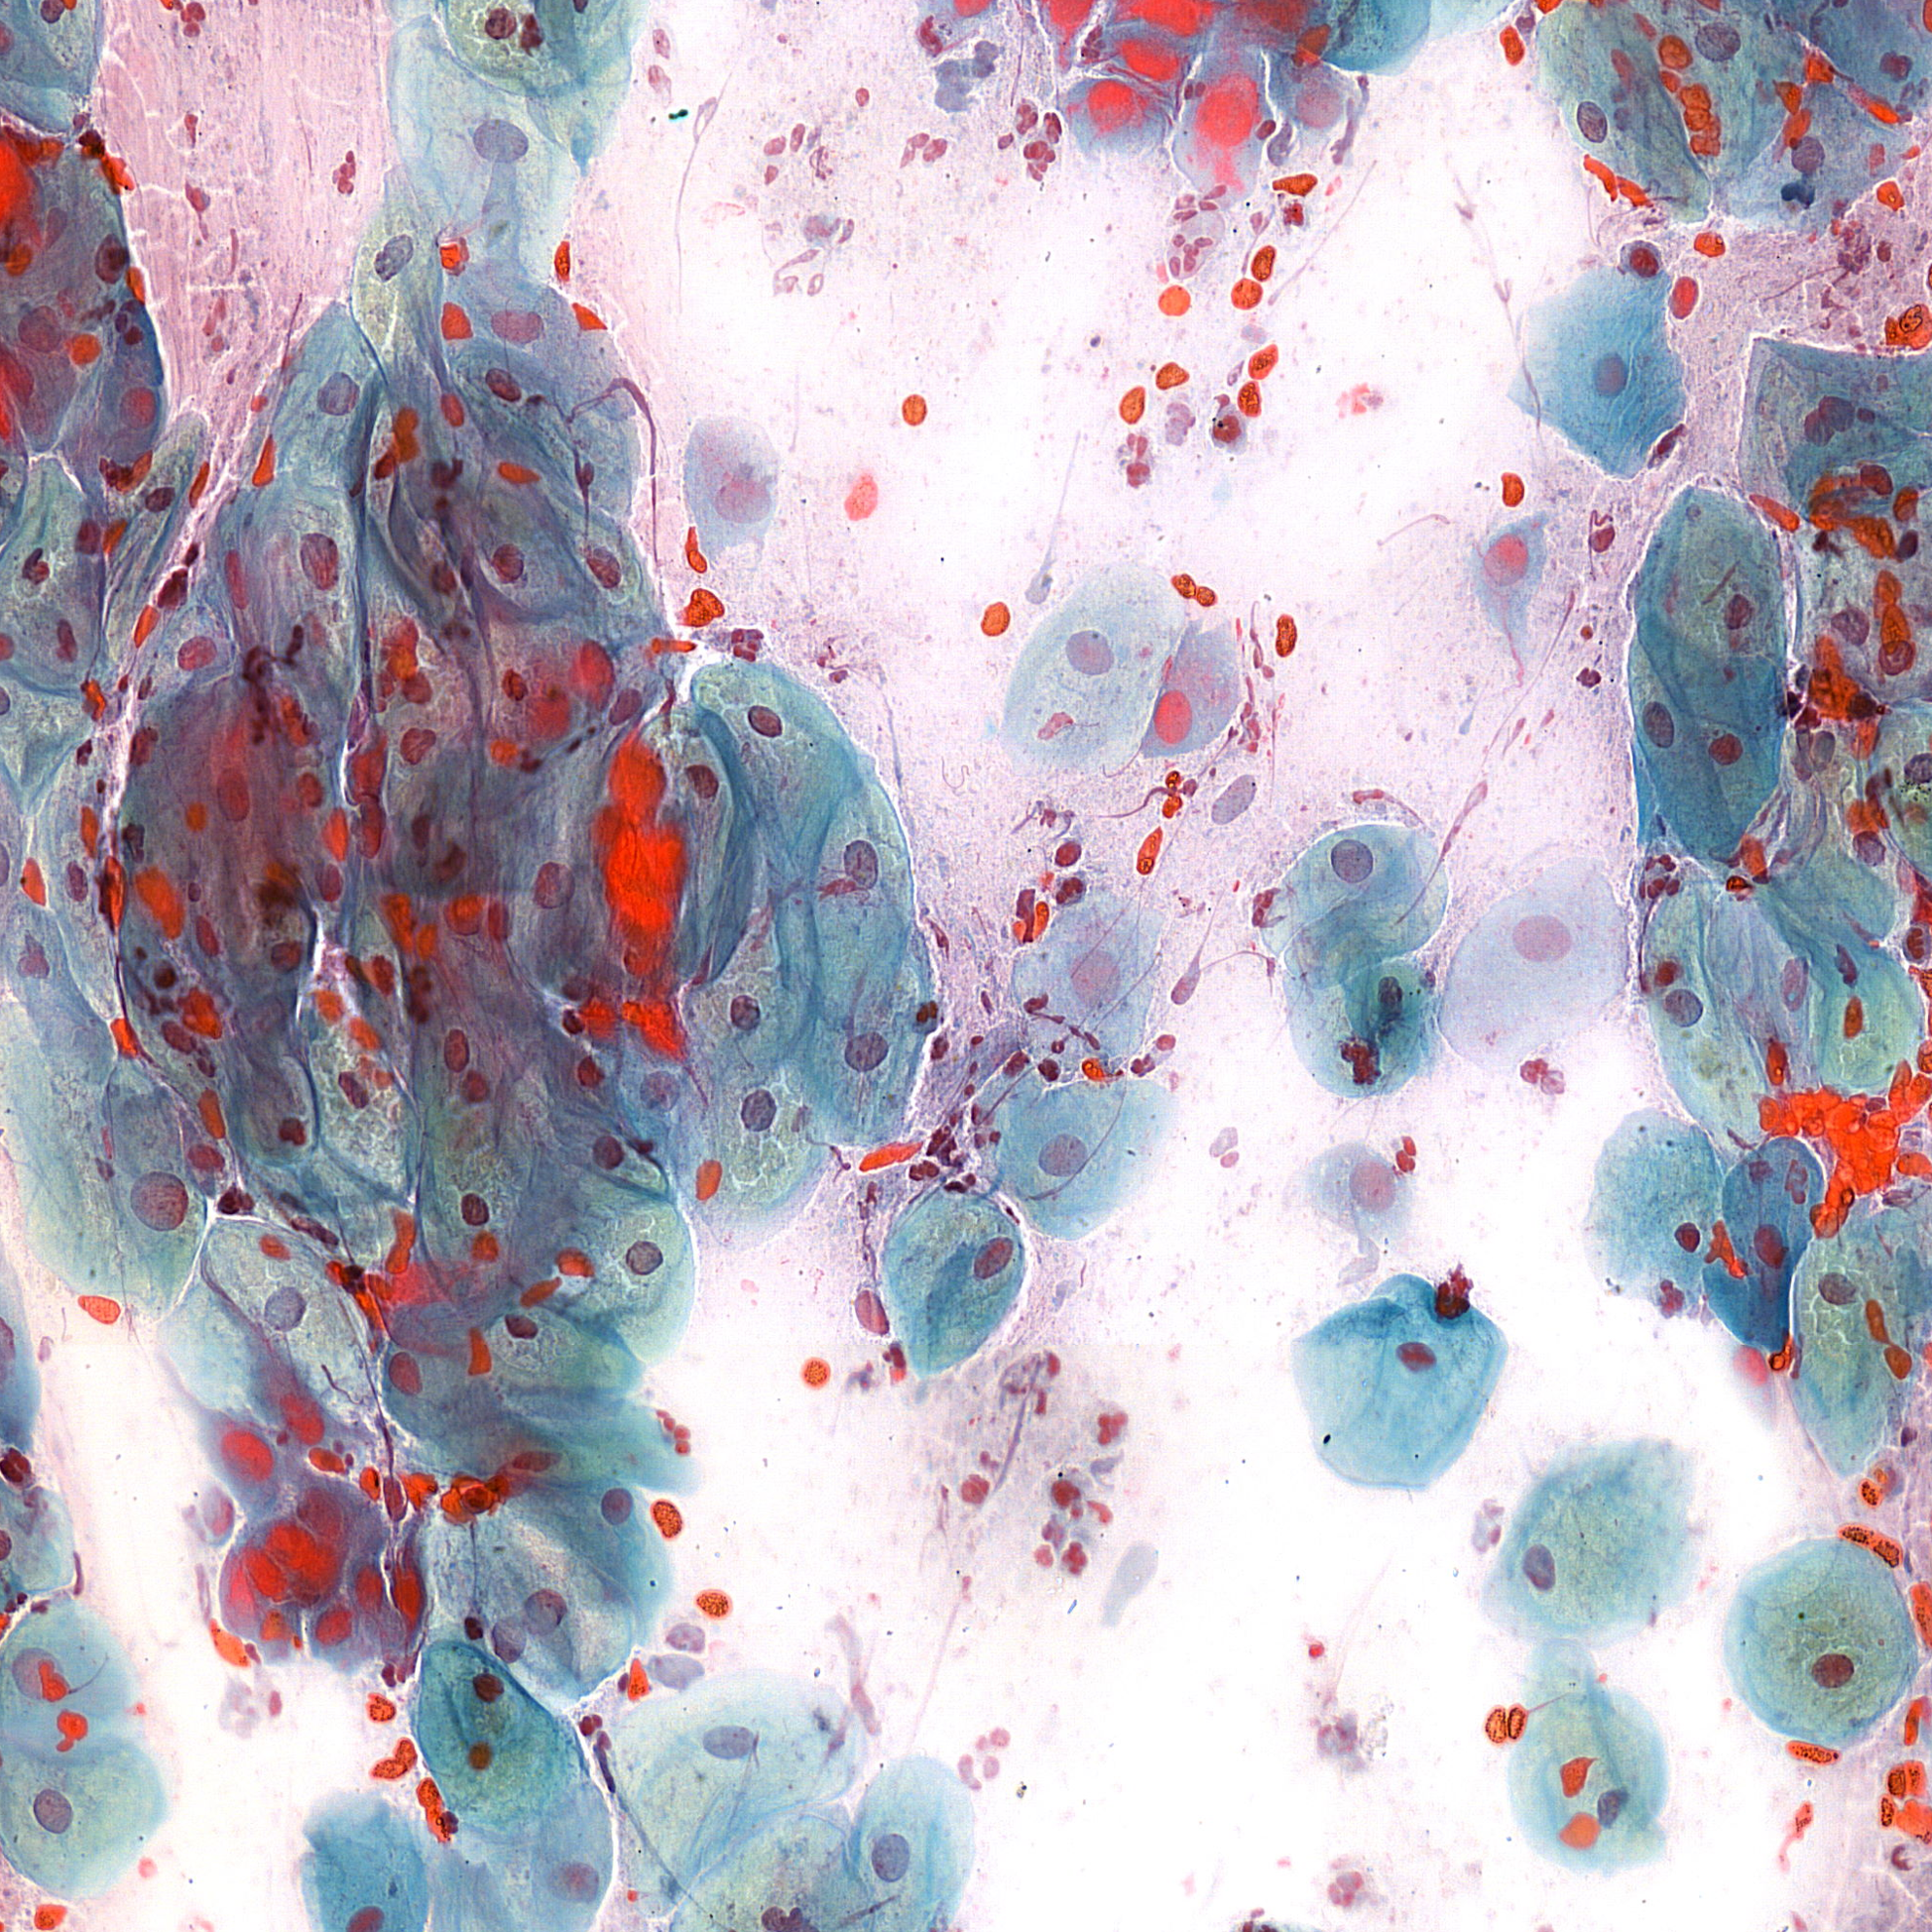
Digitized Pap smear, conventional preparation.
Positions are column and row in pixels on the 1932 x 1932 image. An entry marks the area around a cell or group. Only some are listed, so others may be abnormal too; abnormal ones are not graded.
- column 1605, row 369: normal cells (NILM)
- column 1061, row 1154: epithelial cell abnormality
- column 1391, row 1386: normal cells (NILM)
- column 1801, row 1647: normal cells (NILM)